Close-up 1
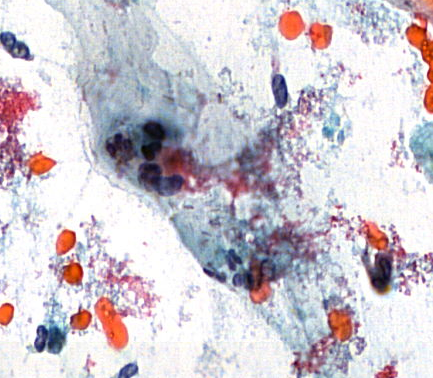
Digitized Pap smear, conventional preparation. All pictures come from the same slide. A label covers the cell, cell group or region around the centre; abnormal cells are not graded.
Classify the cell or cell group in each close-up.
Negative for intraepithelial lesion or malignancy (NILM).
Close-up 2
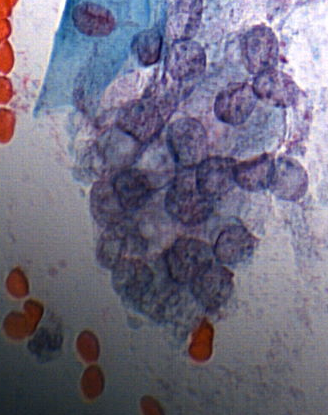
Interpretation: negative for intraepithelial lesion or malignancy (NILM).
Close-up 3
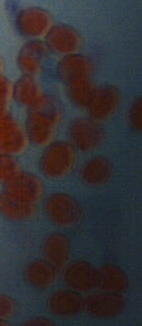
Unsuitable for assessment.
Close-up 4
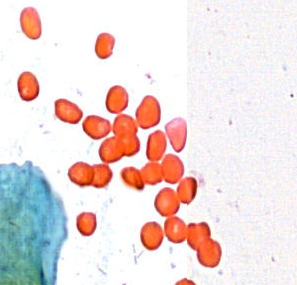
Interpretation: unsuitable for assessment.